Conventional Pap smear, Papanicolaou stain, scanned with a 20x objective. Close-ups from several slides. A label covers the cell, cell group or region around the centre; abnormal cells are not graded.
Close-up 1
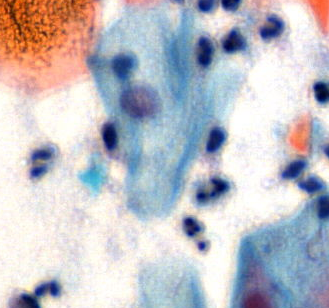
Unsuitable for assessment.
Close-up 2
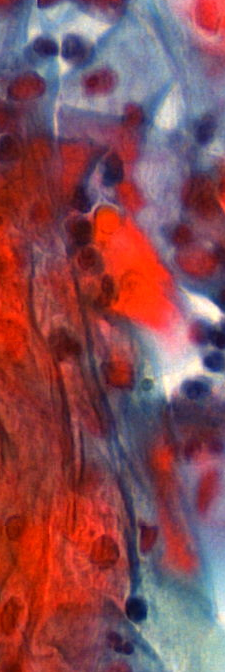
Seen here: normal, NILM.
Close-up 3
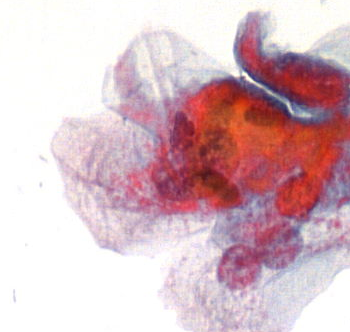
Abnormal epithelial cells.
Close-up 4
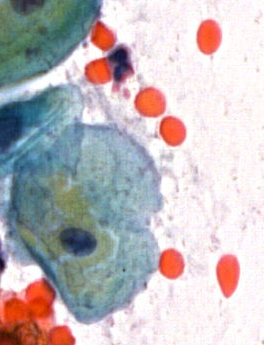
Normal, NILM.
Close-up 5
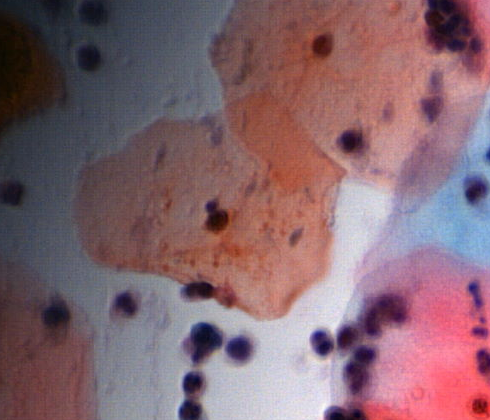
Classified as normal, NILM.
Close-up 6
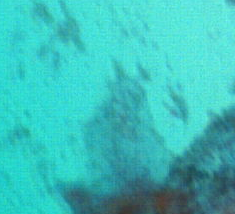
Classified as unsuitable for assessment.